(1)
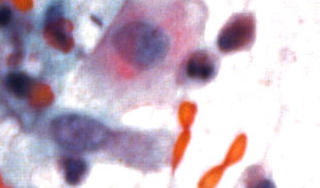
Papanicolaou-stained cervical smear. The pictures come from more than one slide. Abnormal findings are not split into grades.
Read as no epithelial abnormality (NILM).
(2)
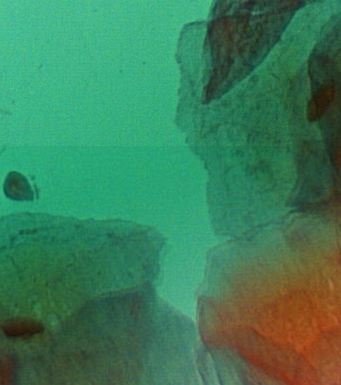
Read as not suitable for evaluation.
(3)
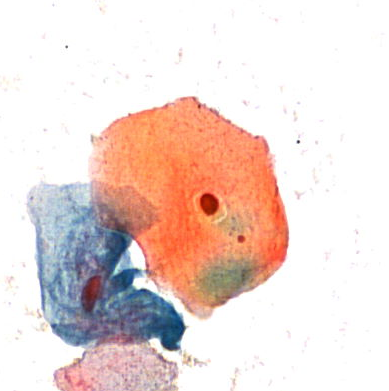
No epithelial abnormality (NILM).
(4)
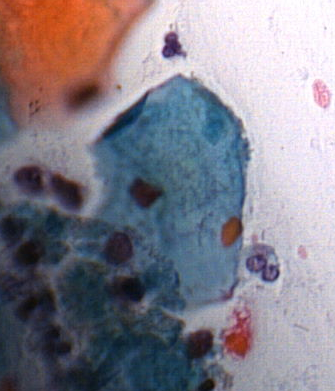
Read as no epithelial abnormality (NILM).
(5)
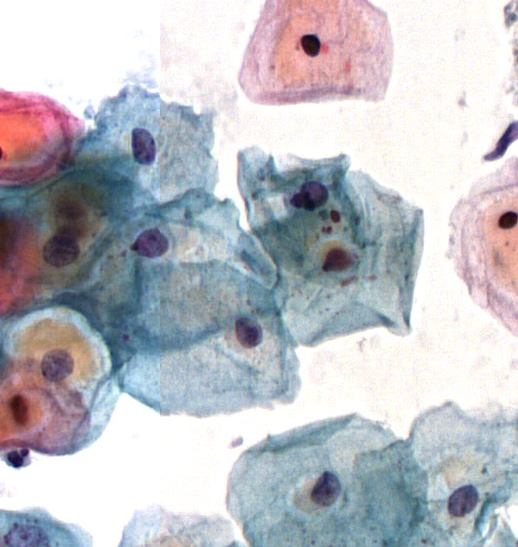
Read as no epithelial abnormality (NILM).
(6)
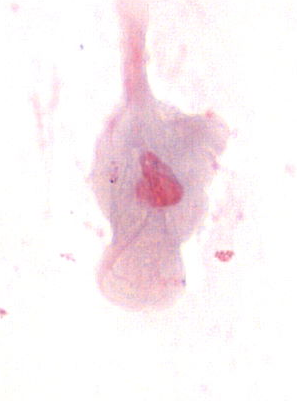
Seen here: abnormal epithelial cells.